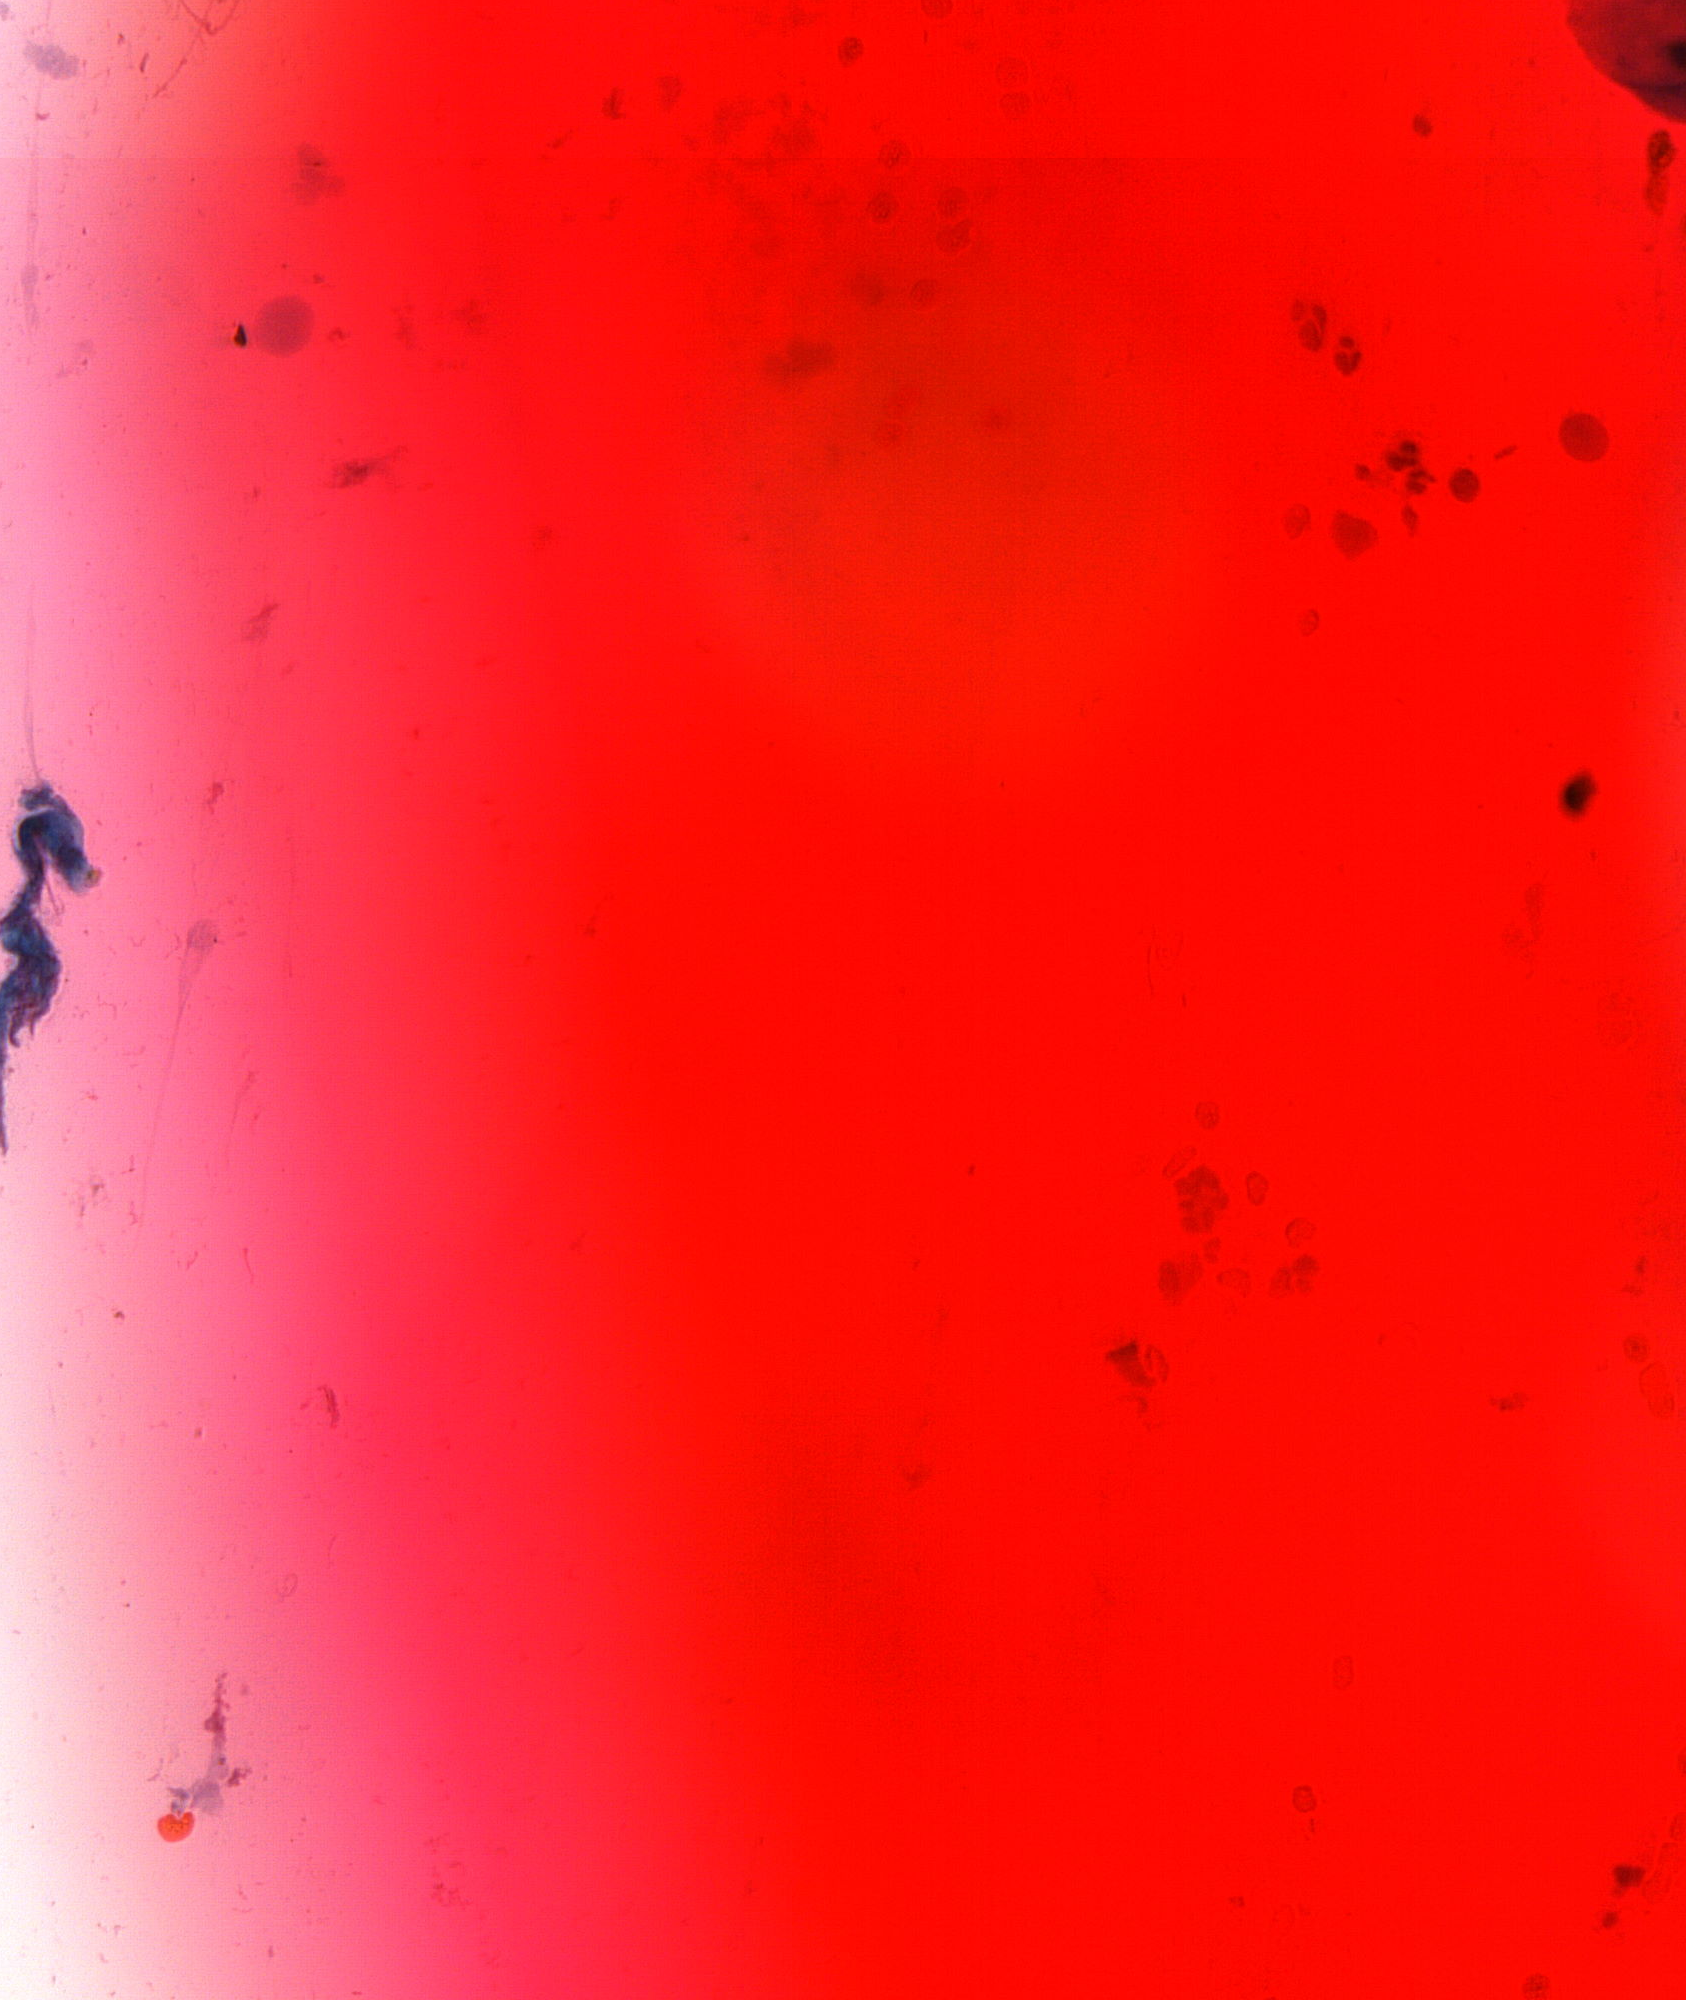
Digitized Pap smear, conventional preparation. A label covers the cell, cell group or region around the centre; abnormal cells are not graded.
Seen here: unsuitable for assessment.